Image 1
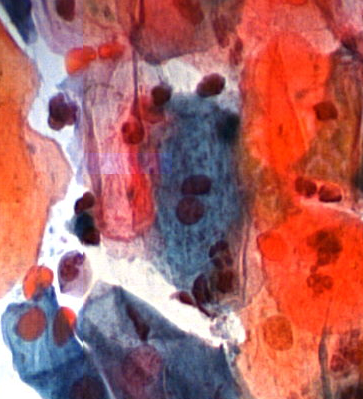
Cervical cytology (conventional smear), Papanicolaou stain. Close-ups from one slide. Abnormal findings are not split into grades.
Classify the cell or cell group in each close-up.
Interpretation: normal cells (NILM).
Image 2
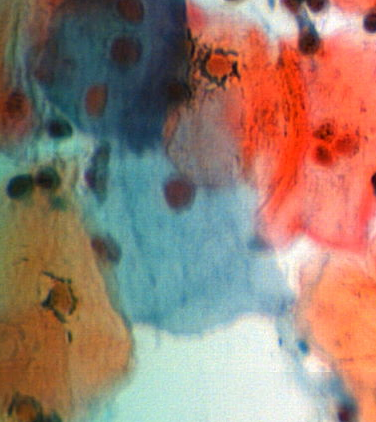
Read as unsuitable for assessment.